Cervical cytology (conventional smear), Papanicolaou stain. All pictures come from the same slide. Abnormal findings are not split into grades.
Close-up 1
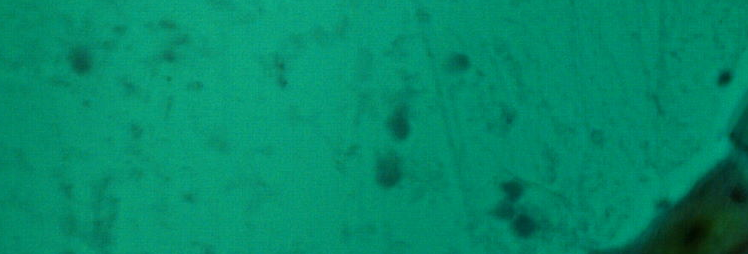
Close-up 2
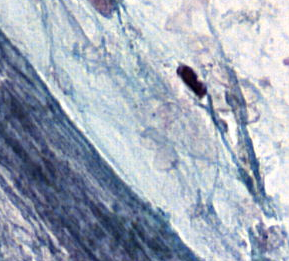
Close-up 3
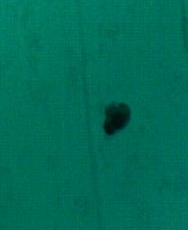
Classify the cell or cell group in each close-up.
Close-up 1: not interpretable
Close-up 2: not interpretable
Close-up 3: not interpretable